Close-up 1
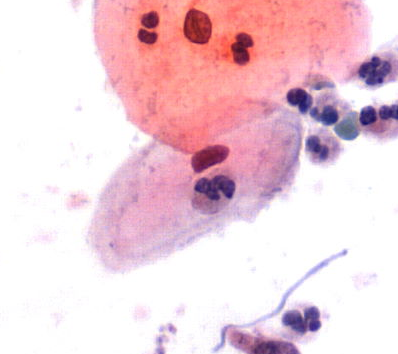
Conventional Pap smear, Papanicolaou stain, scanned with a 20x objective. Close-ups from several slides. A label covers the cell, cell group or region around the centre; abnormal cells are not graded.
Screening result: negative for intraepithelial lesion or malignancy (NILM)
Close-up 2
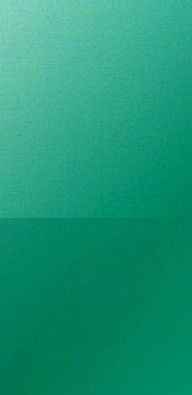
Screening result: unsuitable for assessment
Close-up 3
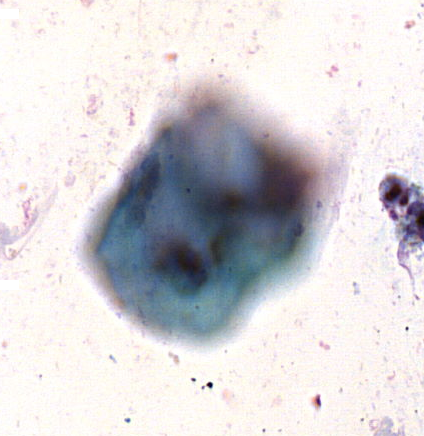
Screening result: unsuitable for assessment
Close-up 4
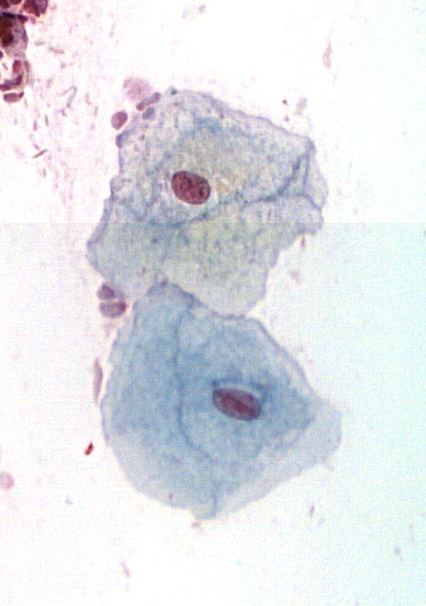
Screening result: negative for intraepithelial lesion or malignancy (NILM)